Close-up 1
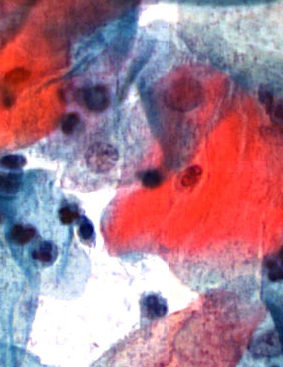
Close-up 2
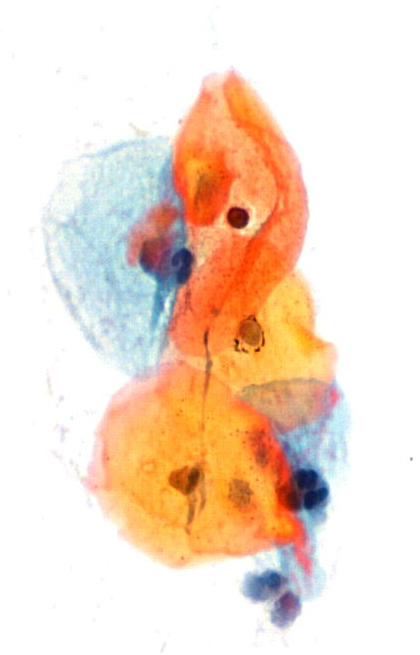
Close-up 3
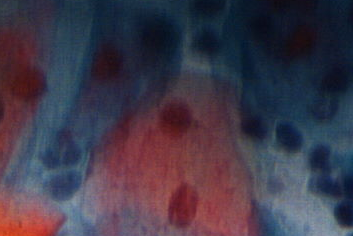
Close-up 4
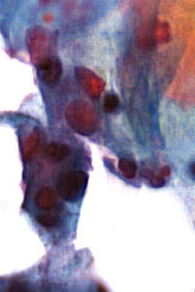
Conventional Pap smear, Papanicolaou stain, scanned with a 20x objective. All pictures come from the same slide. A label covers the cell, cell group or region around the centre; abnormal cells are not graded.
{"close-up_1": "normal cells (NILM)", "close-up_2": "normal cells (NILM)", "close-up_3": "normal cells (NILM)", "close-up_4": "normal cells (NILM)"}